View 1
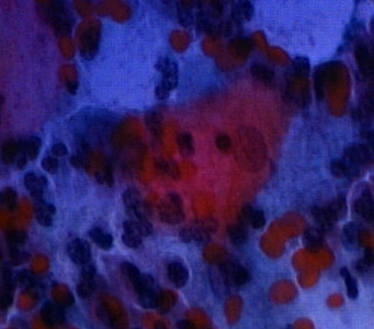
Conventional Pap smear, Papanicolaou stain, scanned with a 20x objective.
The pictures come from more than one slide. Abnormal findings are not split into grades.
Normal cells (NILM).
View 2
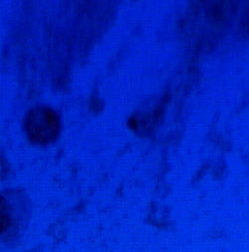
Unsuitable for assessment.
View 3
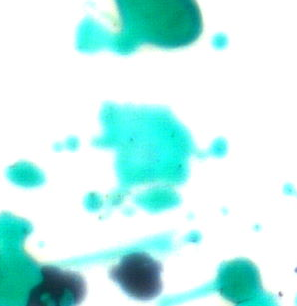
Read as unsuitable for assessment.
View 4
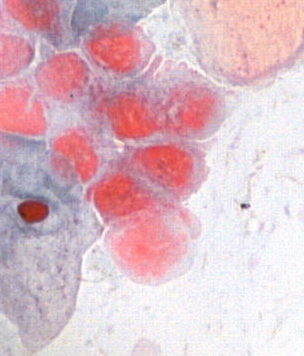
Classified as abnormal cells (epithelial cell abnormality).